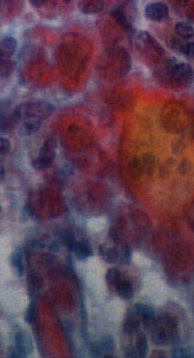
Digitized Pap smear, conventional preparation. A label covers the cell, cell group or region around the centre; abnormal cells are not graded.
Interpretation: epithelial cell abnormality.